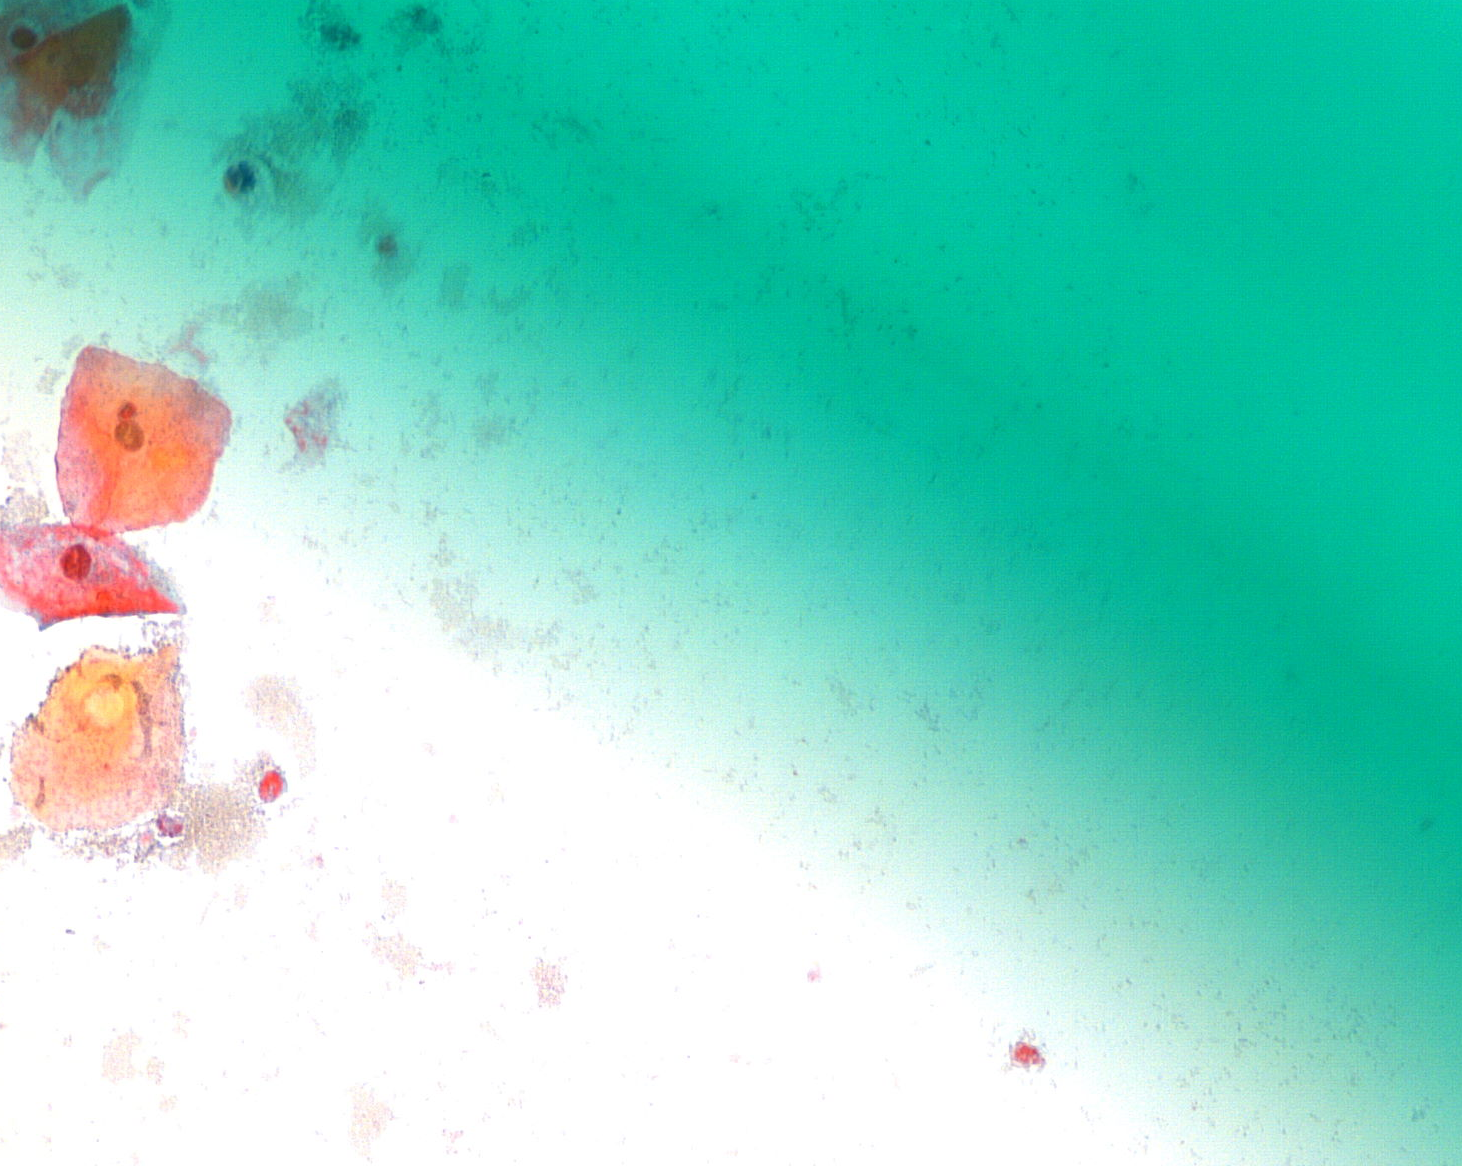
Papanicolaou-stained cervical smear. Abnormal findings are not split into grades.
{"screening_result": "normal cells (NILM)"}